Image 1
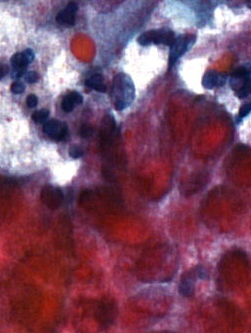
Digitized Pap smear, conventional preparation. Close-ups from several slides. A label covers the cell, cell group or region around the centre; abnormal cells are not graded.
Classified as abnormal cells (epithelial cell abnormality).
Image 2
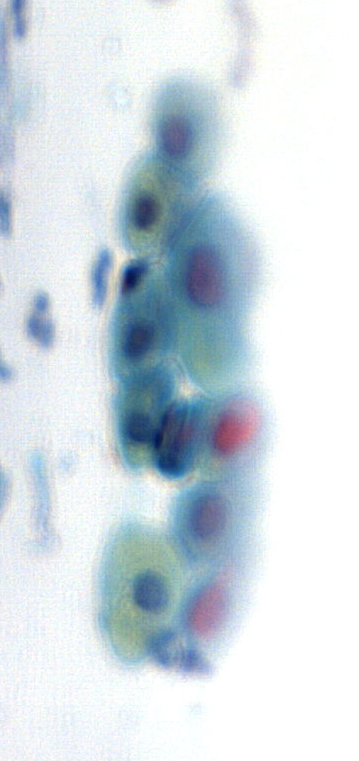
Interpretation: unsuitable for assessment.
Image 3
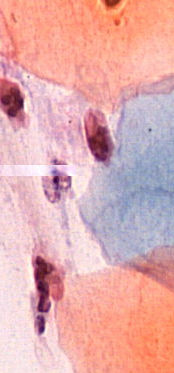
Read as unsuitable for assessment.
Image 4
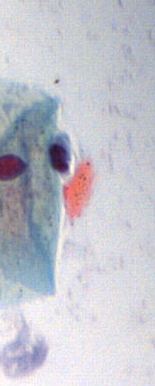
Seen here: unsuitable for assessment.
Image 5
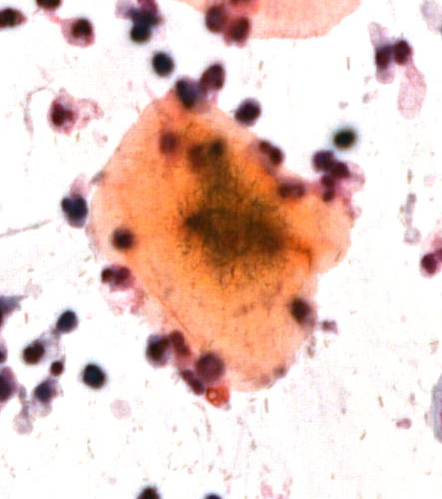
Read as normal cells (NILM).